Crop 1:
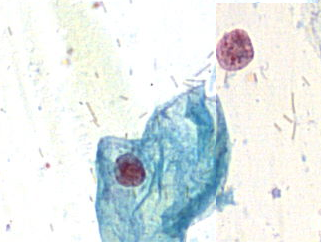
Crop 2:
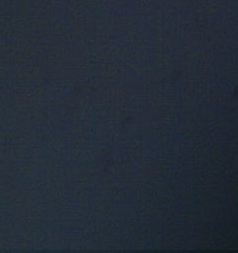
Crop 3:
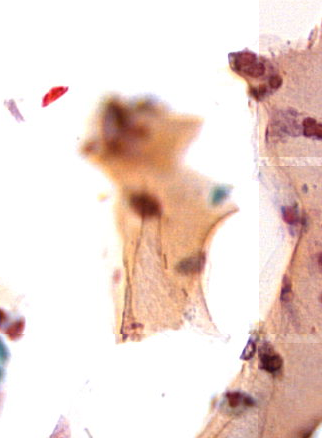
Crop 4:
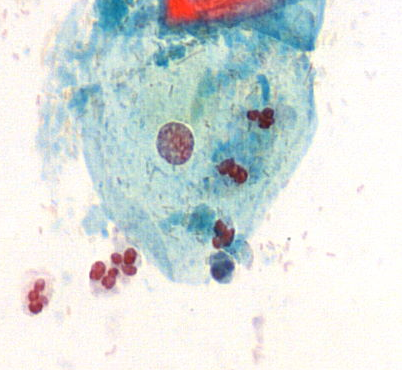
Conventional Pap smear, Papanicolaou stain, scanned with a 20x objective.
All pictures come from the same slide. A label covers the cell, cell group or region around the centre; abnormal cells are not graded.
Crop 1: normal cells (NILM)
Crop 2: not suitable for evaluation
Crop 3: not suitable for evaluation
Crop 4: normal cells (NILM)